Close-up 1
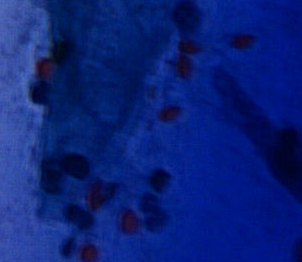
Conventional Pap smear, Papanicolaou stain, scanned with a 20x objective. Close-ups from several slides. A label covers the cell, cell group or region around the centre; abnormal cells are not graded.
Screening result: not interpretable
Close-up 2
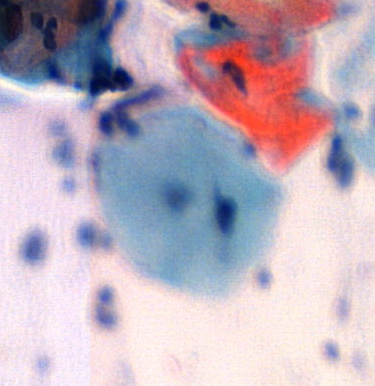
Screening result: not interpretable
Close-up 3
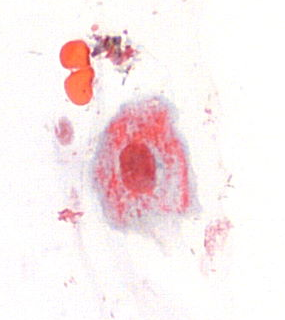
Screening result: no epithelial abnormality (NILM)
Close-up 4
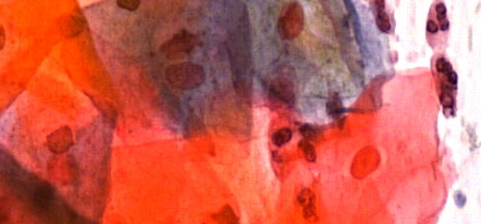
Screening result: no epithelial abnormality (NILM)
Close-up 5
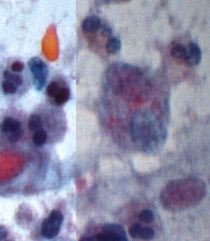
Screening result: not interpretable
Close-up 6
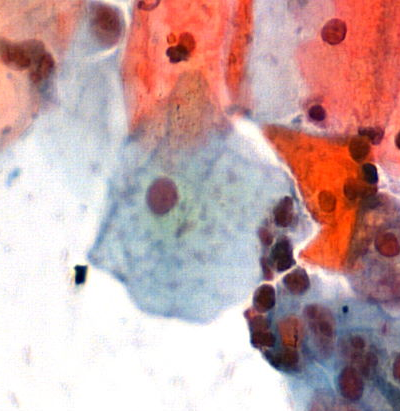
Screening result: no epithelial abnormality (NILM)